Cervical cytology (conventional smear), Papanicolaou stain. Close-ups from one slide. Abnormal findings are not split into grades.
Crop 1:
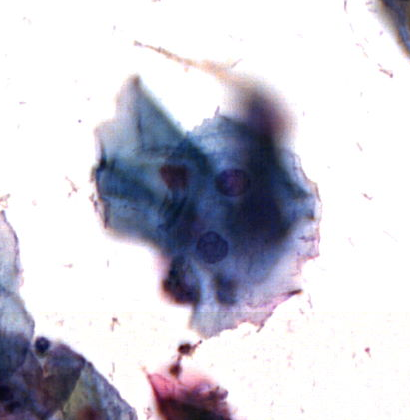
Interpretation: not interpretable.
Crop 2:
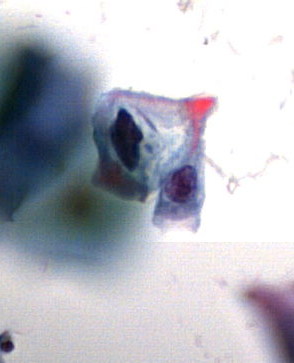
Seen here: not interpretable.
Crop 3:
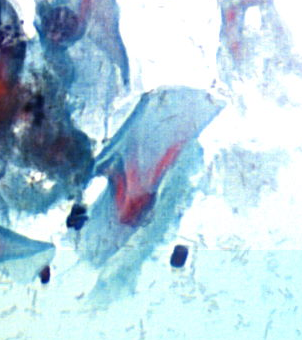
Read as normal, NILM.
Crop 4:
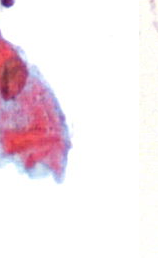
Interpretation: not interpretable.
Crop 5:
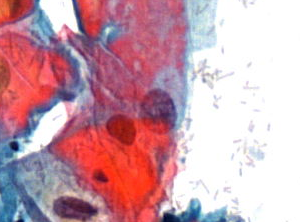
Normal, NILM.